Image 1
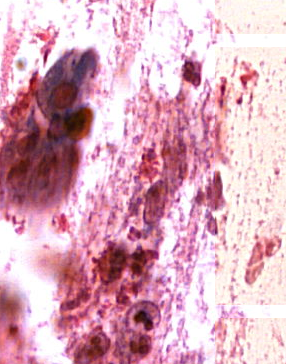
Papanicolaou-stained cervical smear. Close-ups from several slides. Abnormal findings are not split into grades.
{"screening_result": "not interpretable"}
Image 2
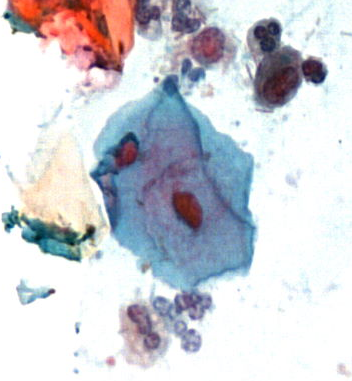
{"screening_result": "normal cells (NILM)"}
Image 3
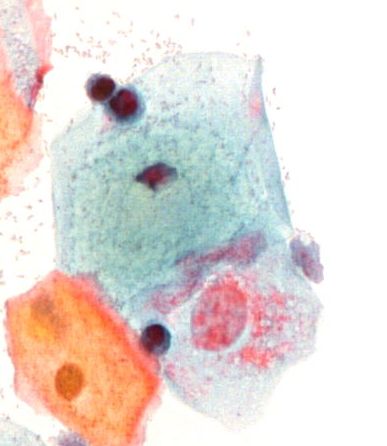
{"screening_result": "abnormal cells (epithelial cell abnormality)"}
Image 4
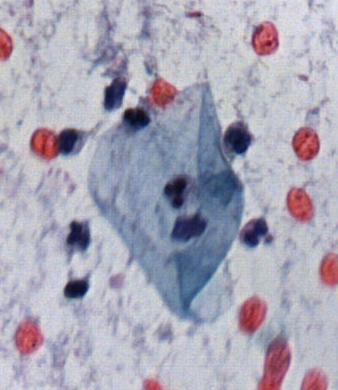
{"screening_result": "normal cells (NILM)"}